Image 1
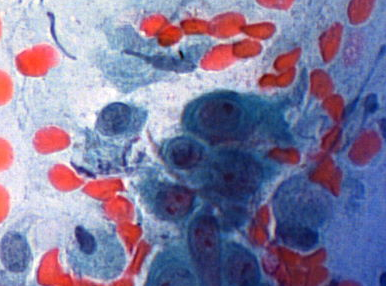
Papanicolaou-stained cervical smear.
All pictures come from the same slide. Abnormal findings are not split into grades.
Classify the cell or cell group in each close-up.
Classified as negative for intraepithelial lesion or malignancy (NILM).
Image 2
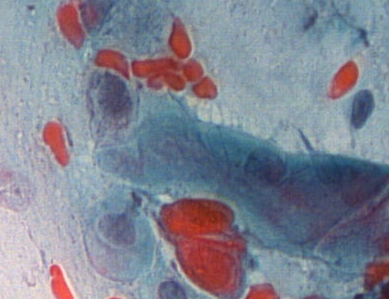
Read as negative for intraepithelial lesion or malignancy (NILM).
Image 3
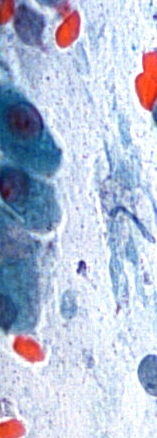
Seen here: not suitable for evaluation.
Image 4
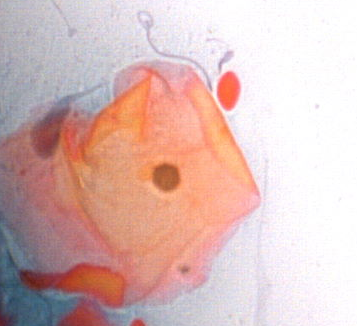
Classified as negative for intraepithelial lesion or malignancy (NILM).
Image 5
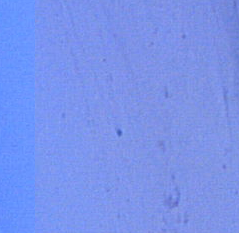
Interpretation: not suitable for evaluation.